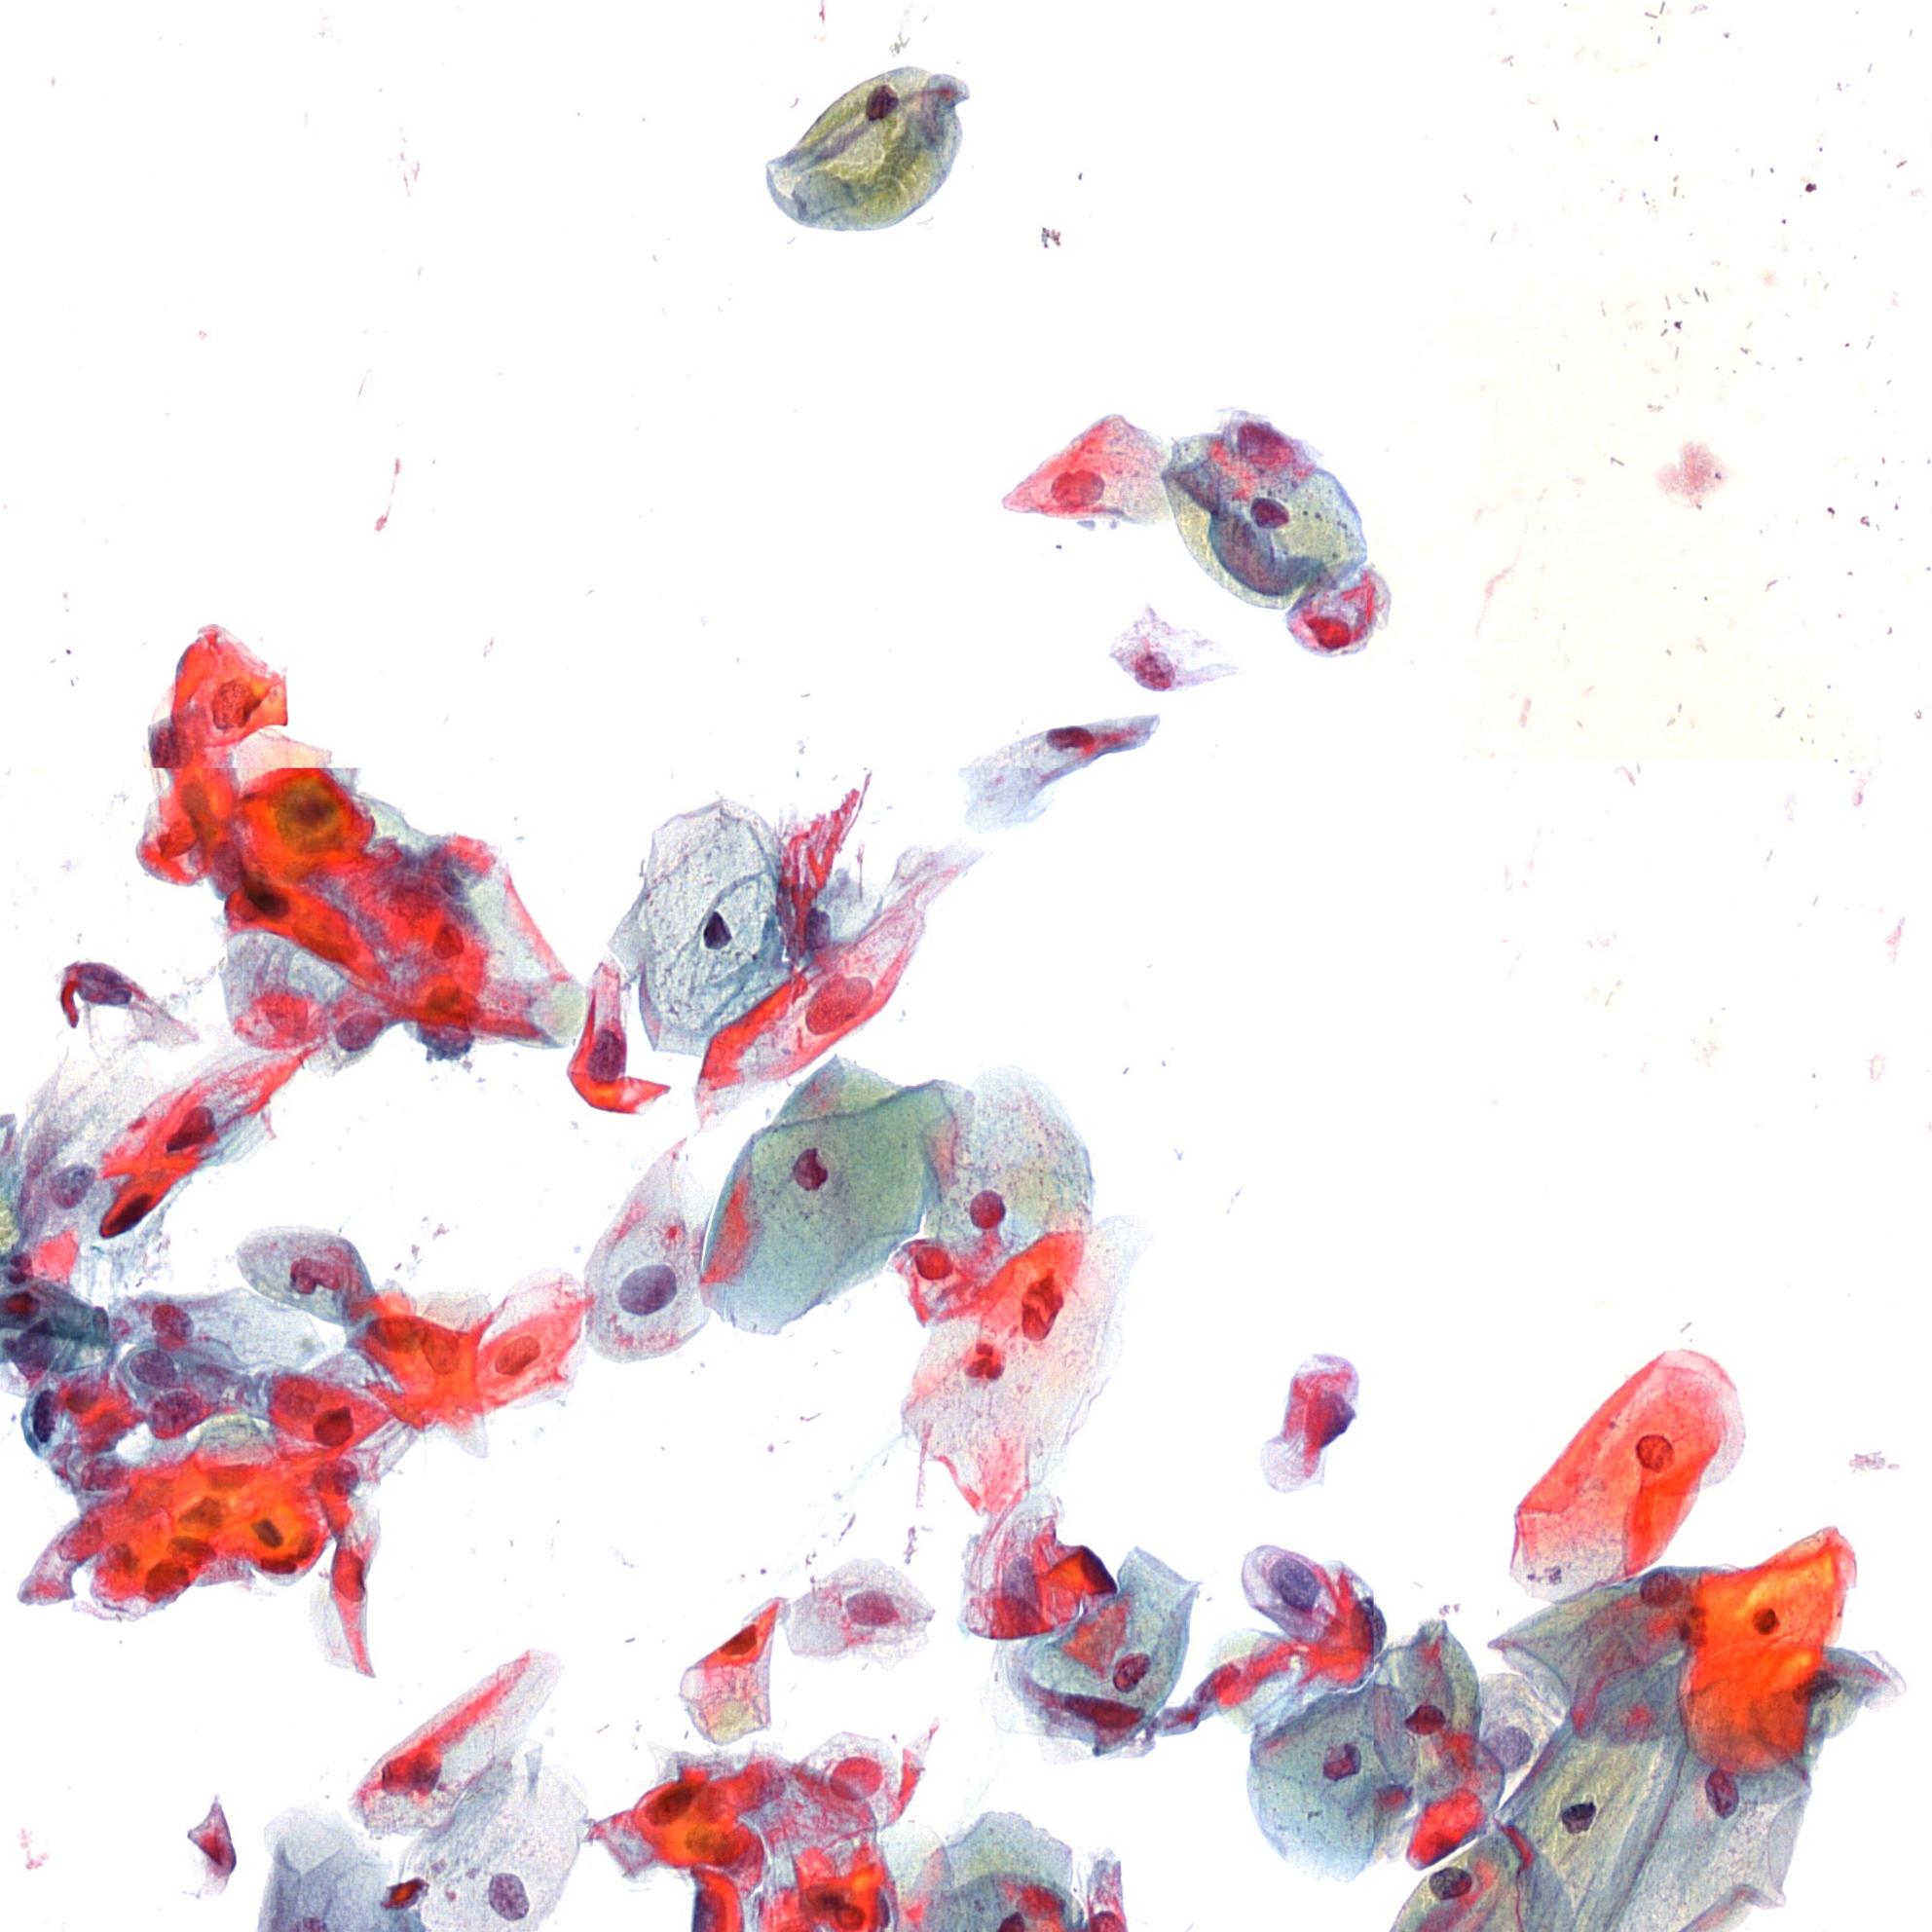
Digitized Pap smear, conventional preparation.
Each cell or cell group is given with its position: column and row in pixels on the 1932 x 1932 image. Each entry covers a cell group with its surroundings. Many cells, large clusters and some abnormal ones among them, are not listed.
Abnormal cells (epithelial cell abnormality): column 1085, row 463; column 345, row 894; column 1322, row 1764
Negative for intraepithelial lesion or malignancy (NILM): column 866, row 155; column 1622, row 1468; column 1749, row 1656